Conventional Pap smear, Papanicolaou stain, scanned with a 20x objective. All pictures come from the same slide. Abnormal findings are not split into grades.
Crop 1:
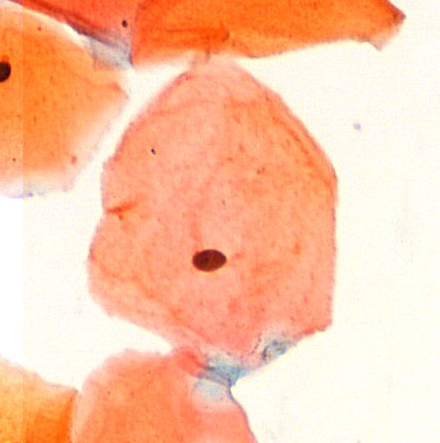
Interpretation: no epithelial abnormality (NILM).
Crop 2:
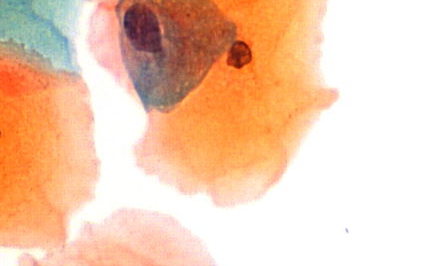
Epithelial cell abnormality.
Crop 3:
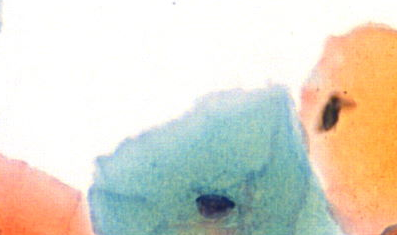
Read as no epithelial abnormality (NILM).